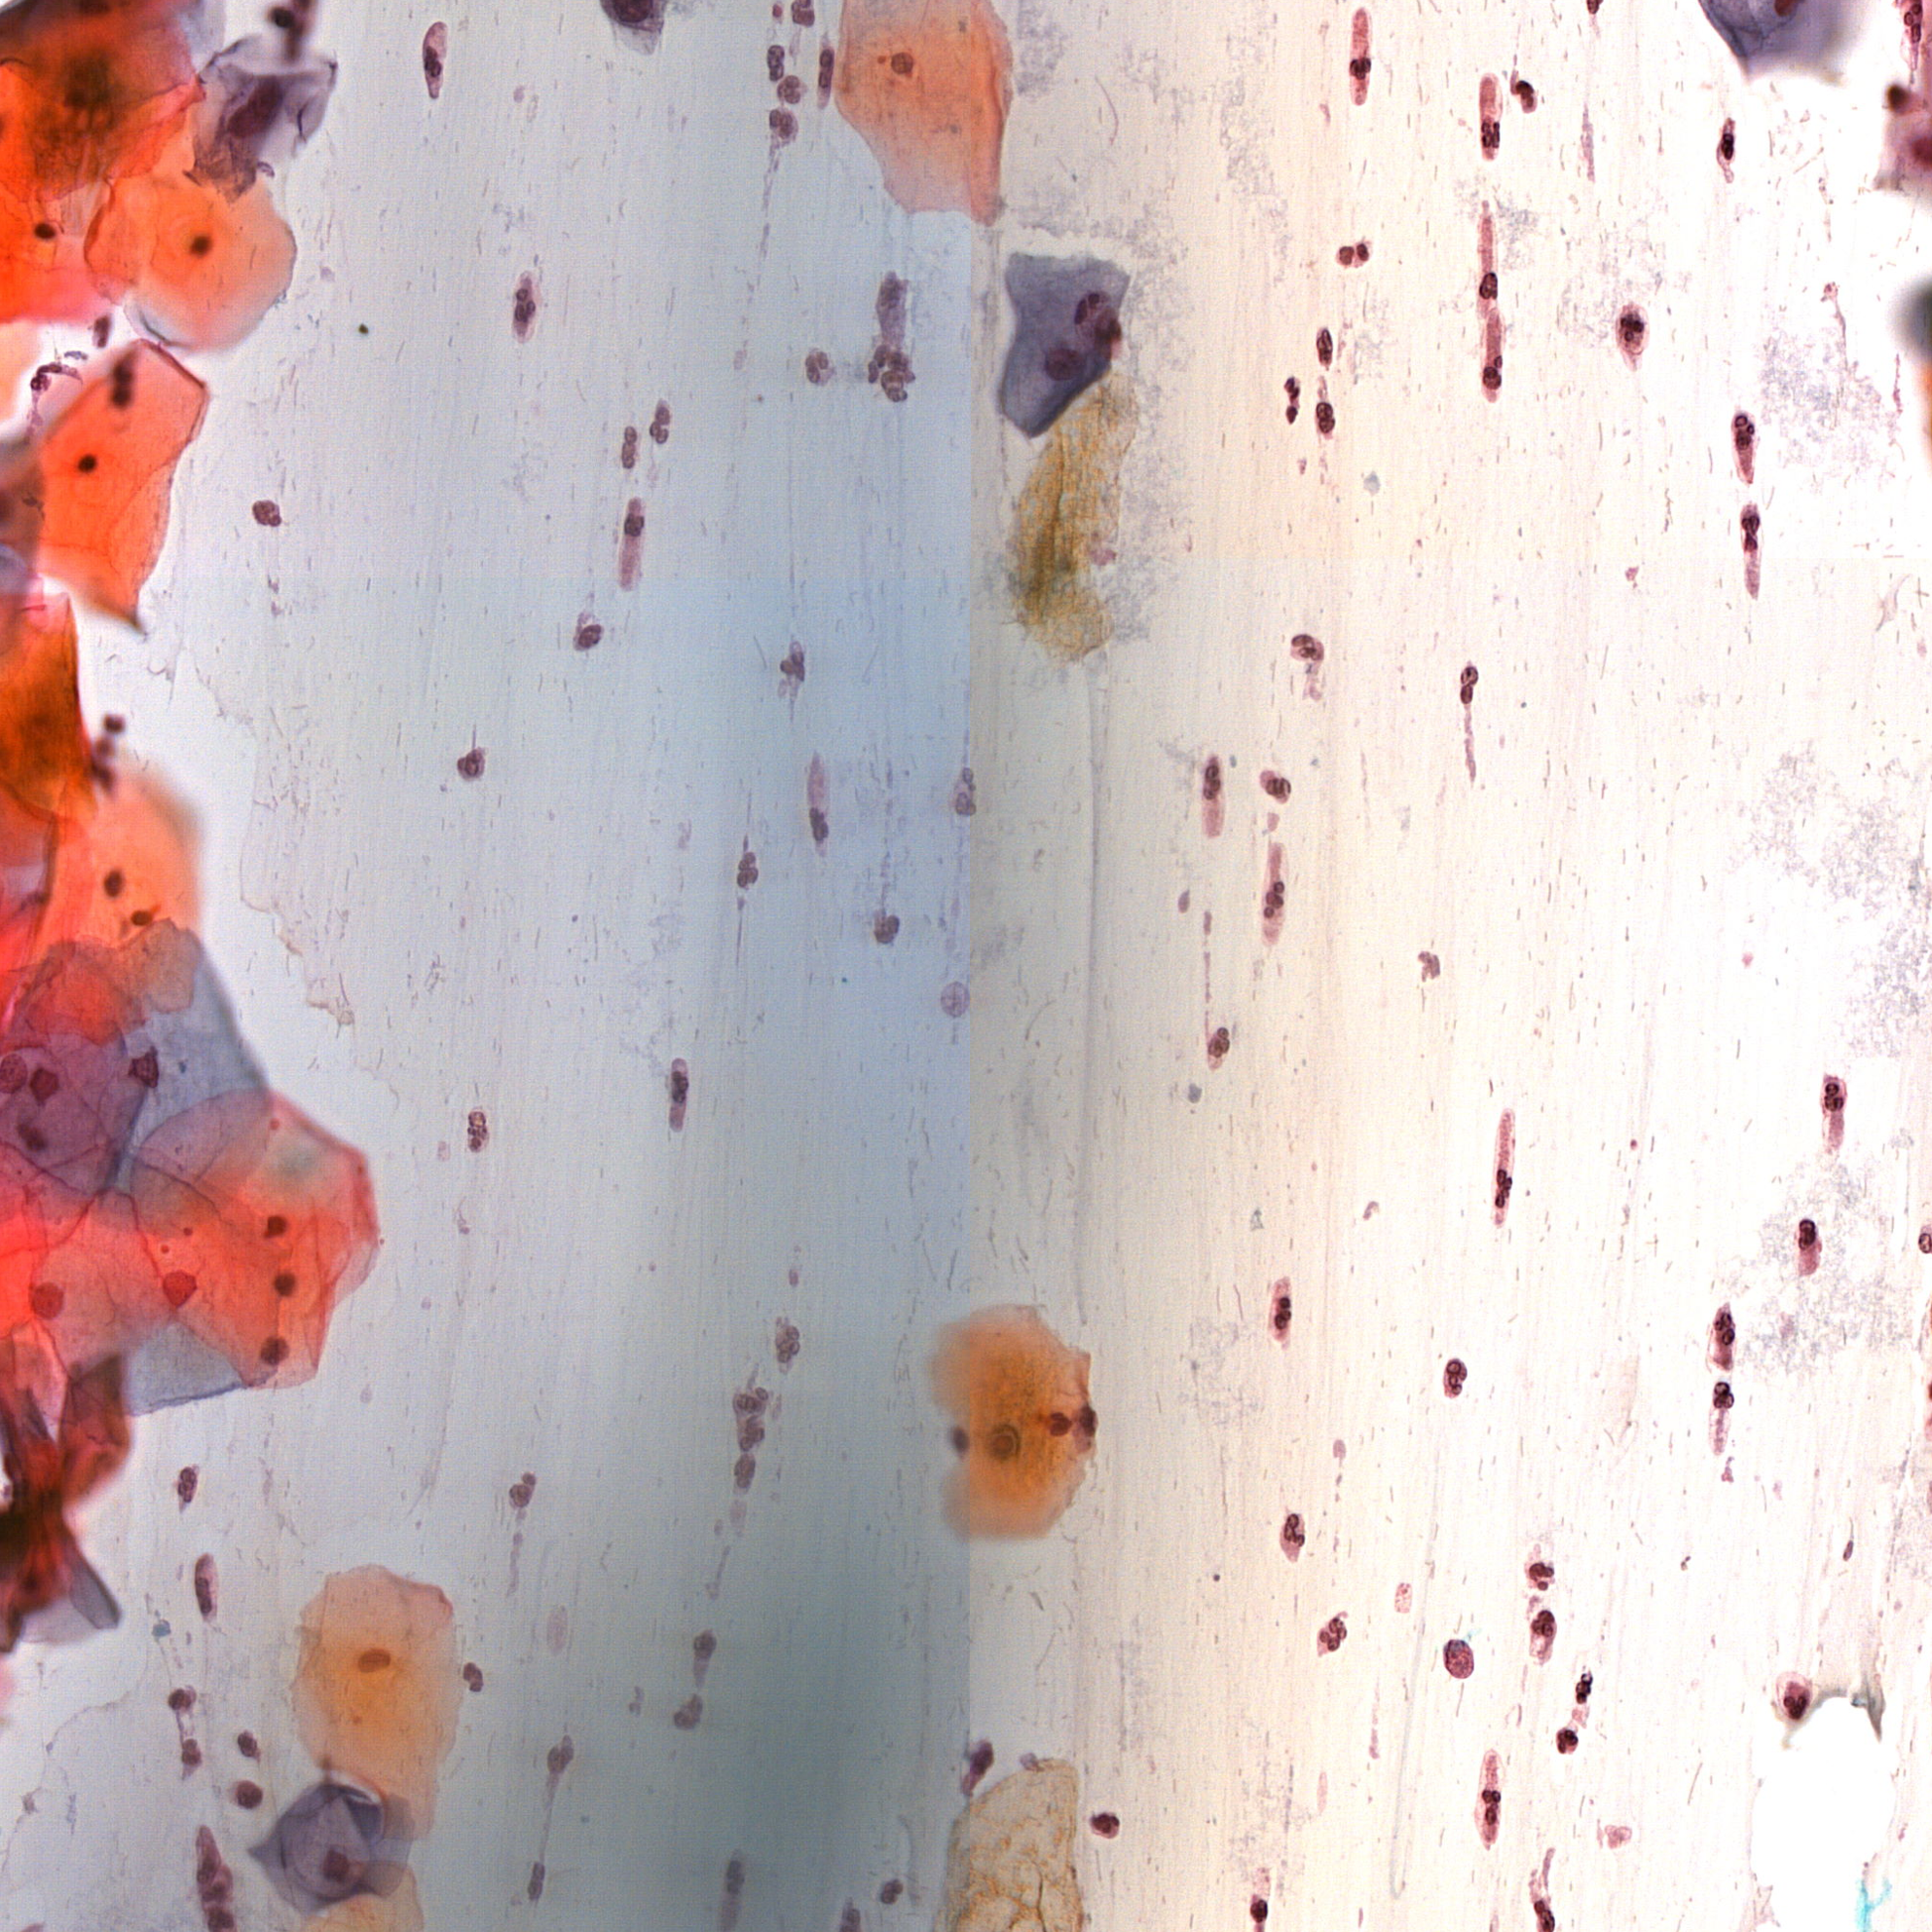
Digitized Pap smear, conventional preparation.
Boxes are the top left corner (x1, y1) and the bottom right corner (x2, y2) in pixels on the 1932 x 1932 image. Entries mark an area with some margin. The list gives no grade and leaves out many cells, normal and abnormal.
1. No epithelial abnormality (NILM): x1=0, y1=336, x2=137, y2=707